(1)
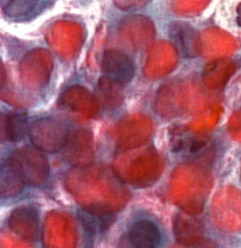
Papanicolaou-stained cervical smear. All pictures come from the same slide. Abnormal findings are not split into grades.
Interpretation: epithelial cell abnormality.
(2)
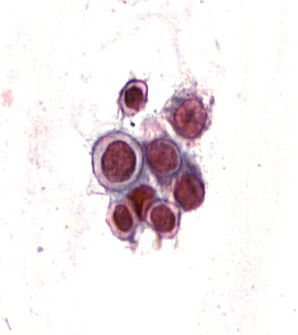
Seen here: epithelial cell abnormality.